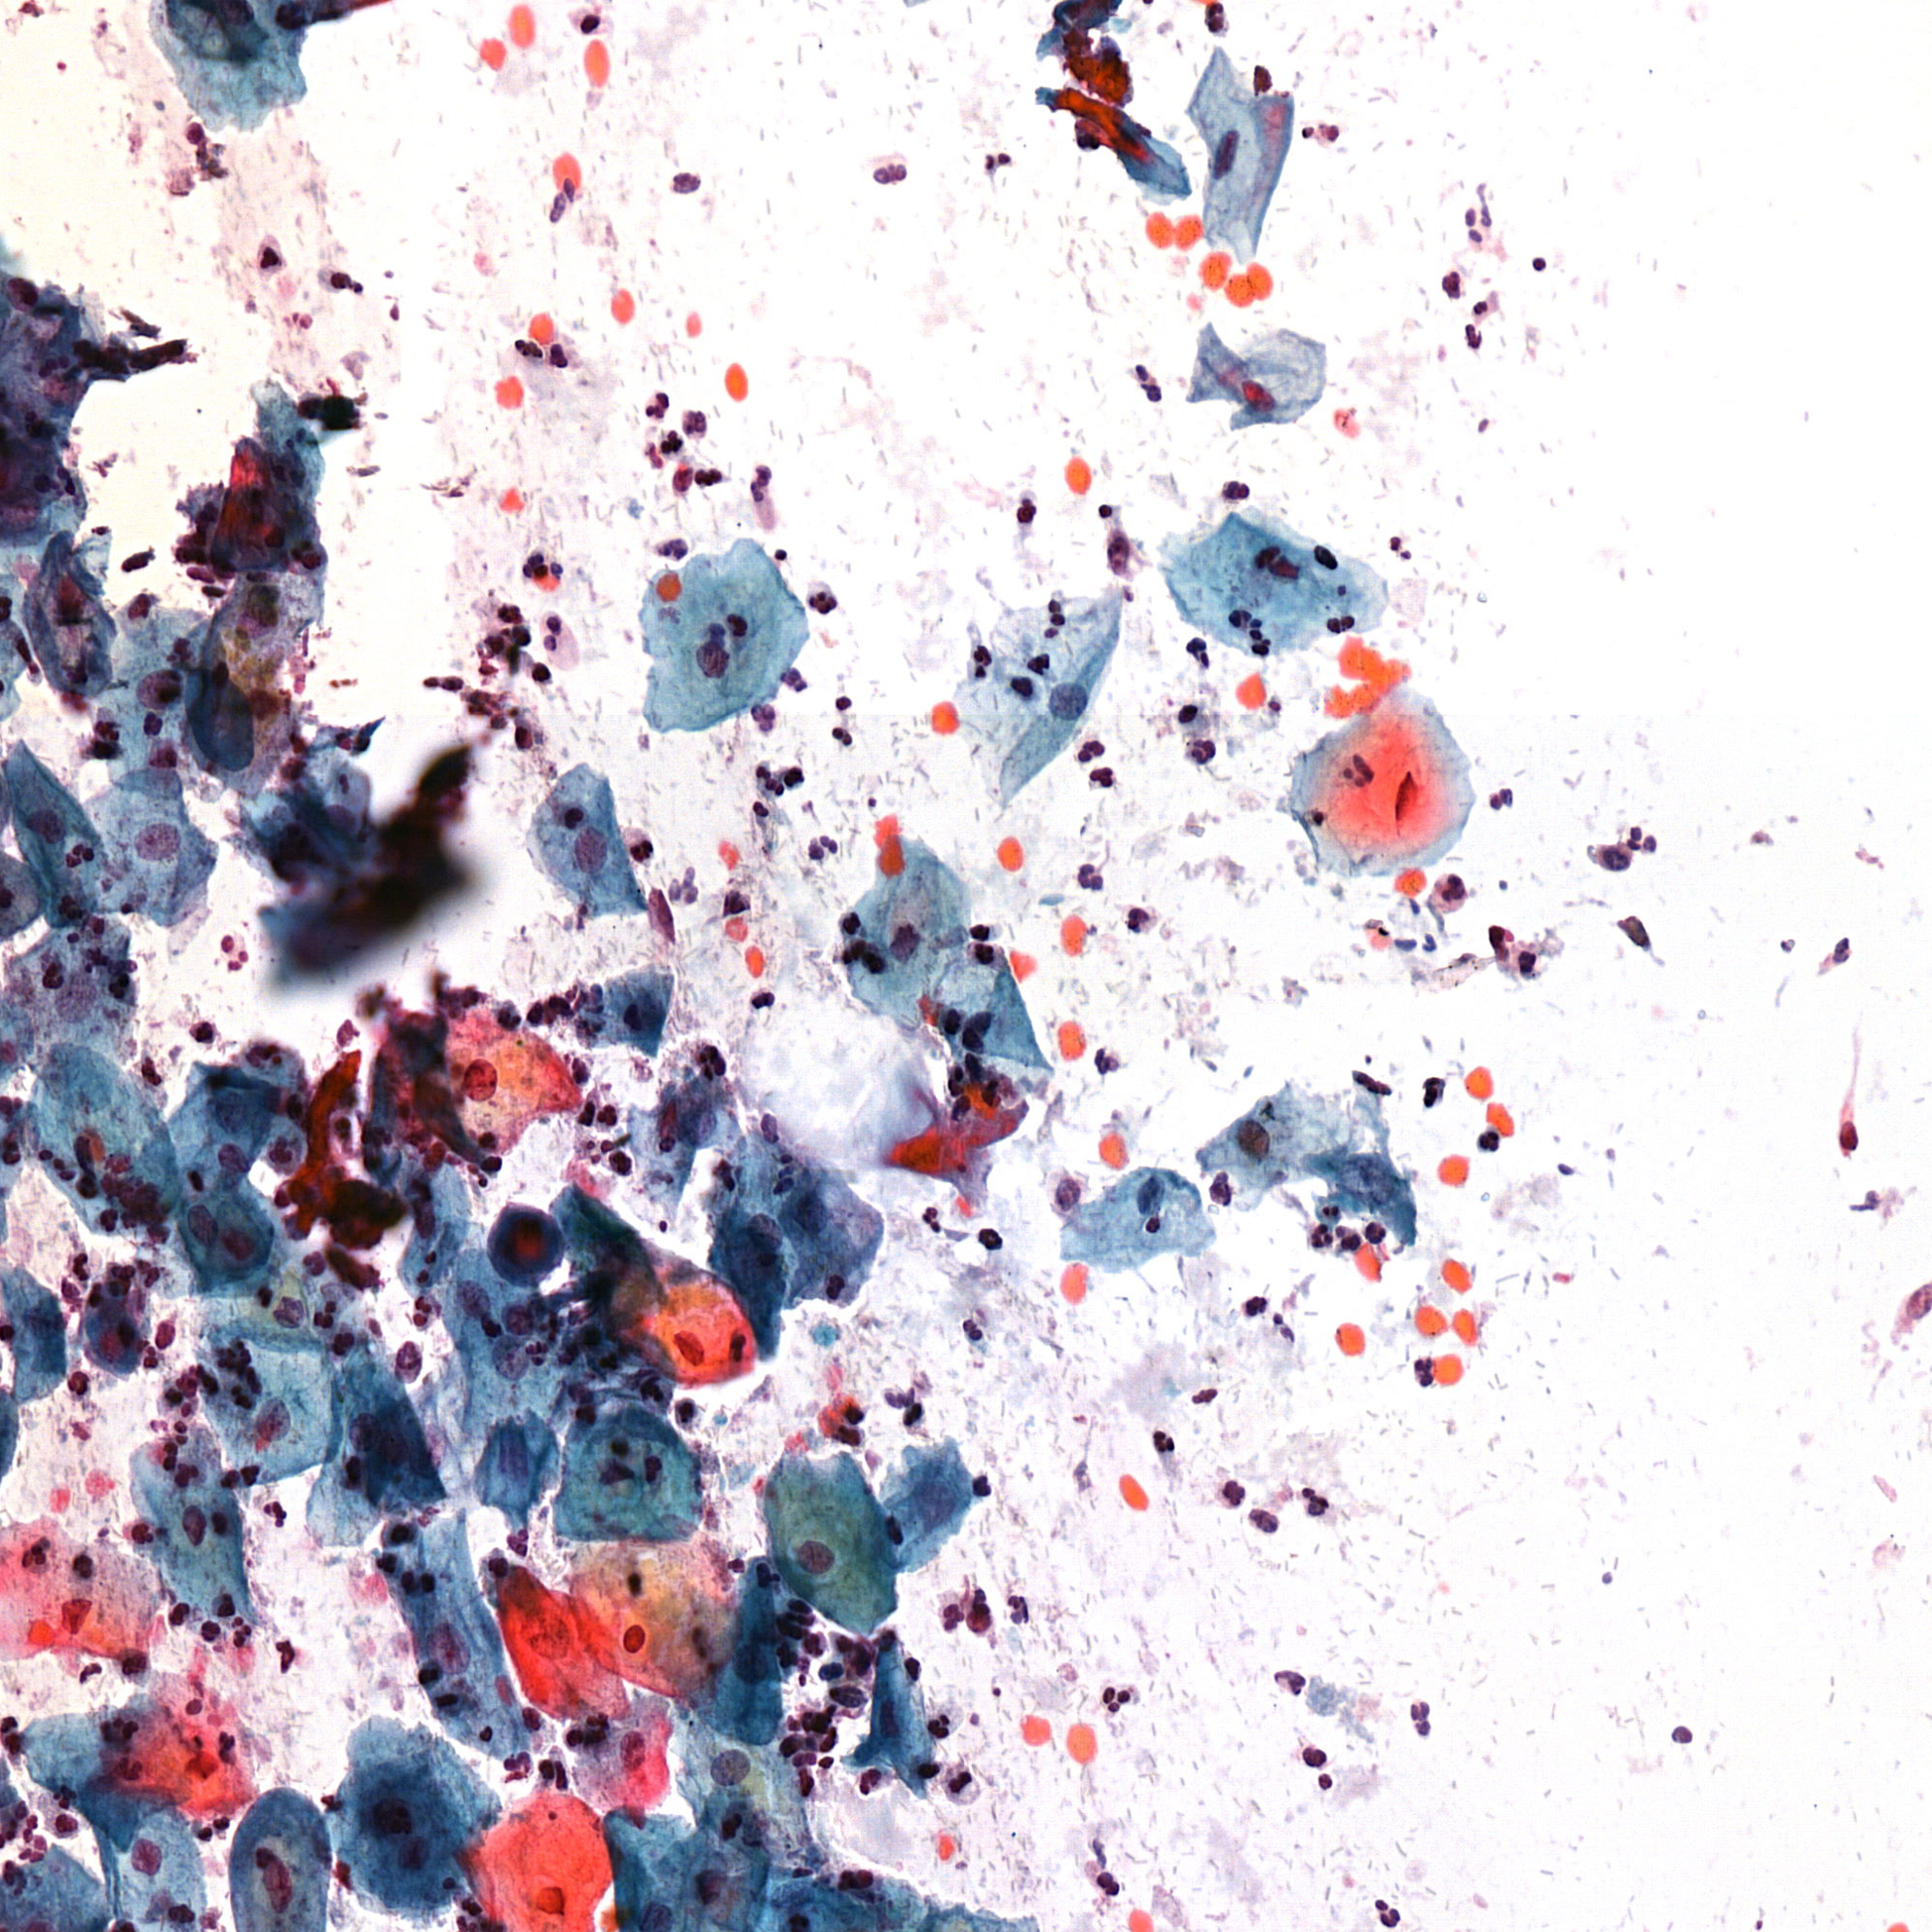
Conventional Pap smear, Papanicolaou stain, scanned with a 20x objective.
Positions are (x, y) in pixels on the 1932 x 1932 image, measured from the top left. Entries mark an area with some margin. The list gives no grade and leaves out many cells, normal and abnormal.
1. Normal, NILM: (1245, 163)
2. Normal, NILM: (1277, 584)
3. Normal, NILM: (724, 639)
4. Normal, NILM: (1383, 785)
5. Normal, NILM: (591, 845)
6. Normal, NILM: (943, 972)
7. Normal, NILM: (1281, 1141)
8. Normal, NILM: (1138, 1218)
9. Normal, NILM: (794, 1229)
10. Normal, NILM: (613, 1450)
11. Normal, NILM: (193, 1530)
12. Abnormal cells (epithelial cell abnormality): (869, 1538)
13. Normal, NILM: (727, 1687)
14. Normal, NILM: (135, 1765)
15. Normal, NILM: (45, 1901)